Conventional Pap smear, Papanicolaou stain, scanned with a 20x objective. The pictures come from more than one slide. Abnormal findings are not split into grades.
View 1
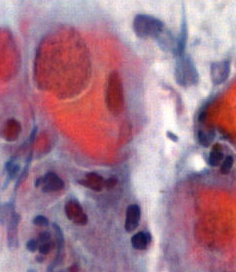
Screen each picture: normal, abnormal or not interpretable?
Interpretation: abnormal epithelial cells.
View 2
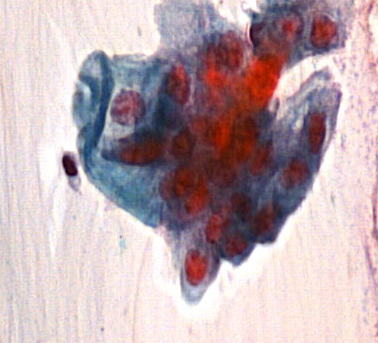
Interpretation: negative for intraepithelial lesion or malignancy (NILM).
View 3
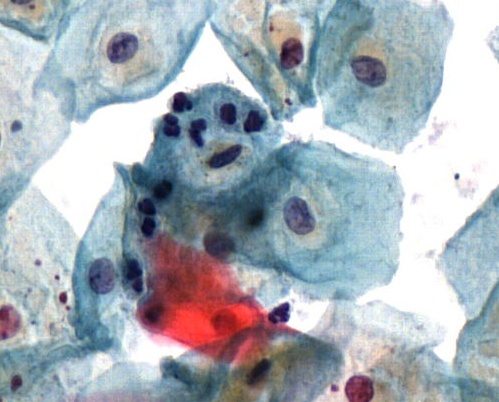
Read as negative for intraepithelial lesion or malignancy (NILM).
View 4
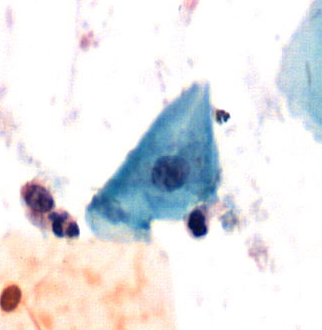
Read as negative for intraepithelial lesion or malignancy (NILM).
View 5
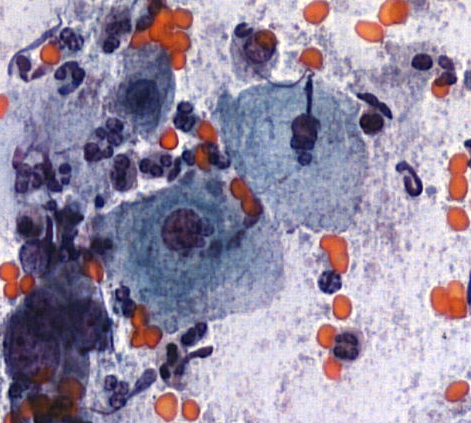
Interpretation: abnormal epithelial cells.